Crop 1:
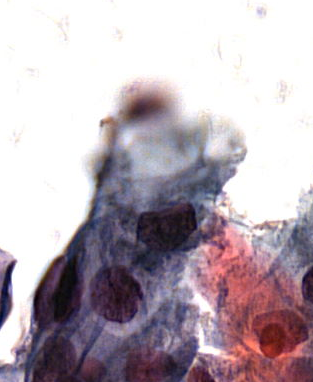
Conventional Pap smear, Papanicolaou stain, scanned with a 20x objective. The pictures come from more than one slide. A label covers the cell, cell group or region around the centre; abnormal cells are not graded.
Screening result: abnormal cells (epithelial cell abnormality)
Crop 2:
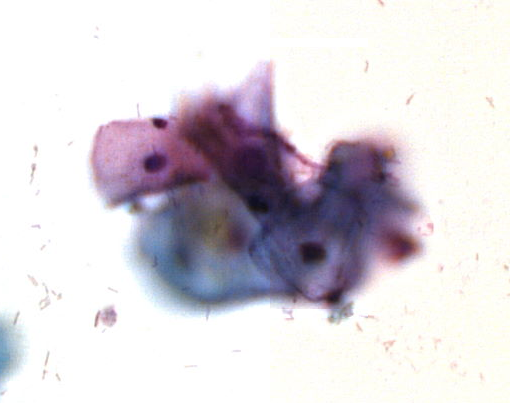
Screening result: not suitable for evaluation
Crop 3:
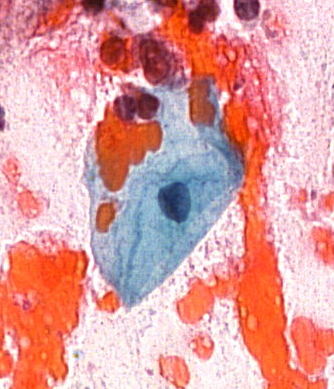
Screening result: normal, NILM
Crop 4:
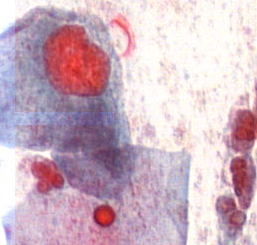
Screening result: abnormal cells (epithelial cell abnormality)
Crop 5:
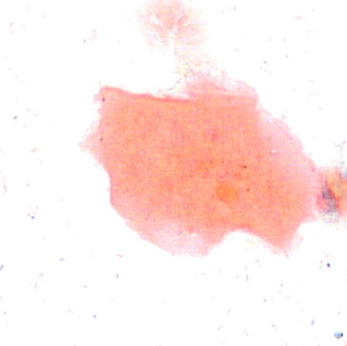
Screening result: not suitable for evaluation